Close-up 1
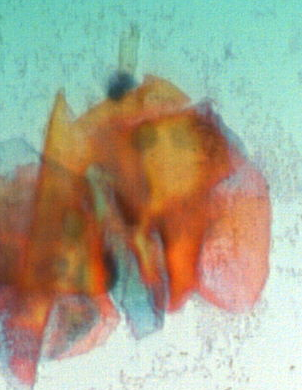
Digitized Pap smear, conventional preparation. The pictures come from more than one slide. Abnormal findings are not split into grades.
Screening result: normal, NILM
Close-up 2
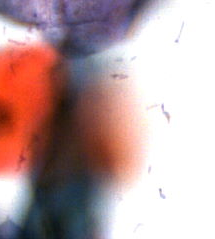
Screening result: not interpretable
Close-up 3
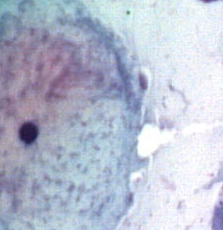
Screening result: normal, NILM
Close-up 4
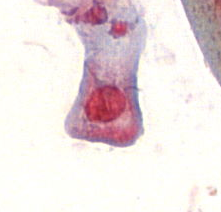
Screening result: normal, NILM
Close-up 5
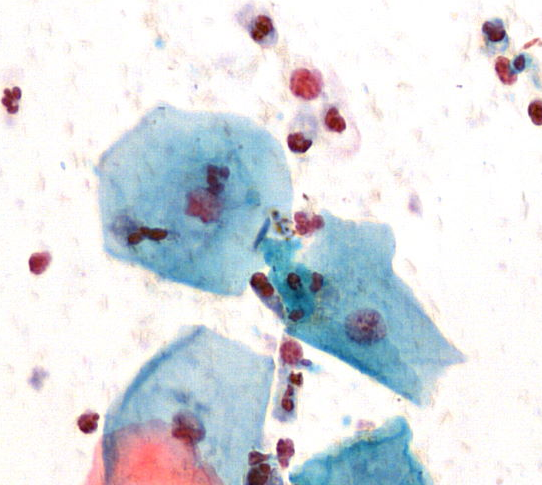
Screening result: normal, NILM
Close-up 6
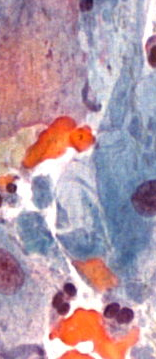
Screening result: not interpretable